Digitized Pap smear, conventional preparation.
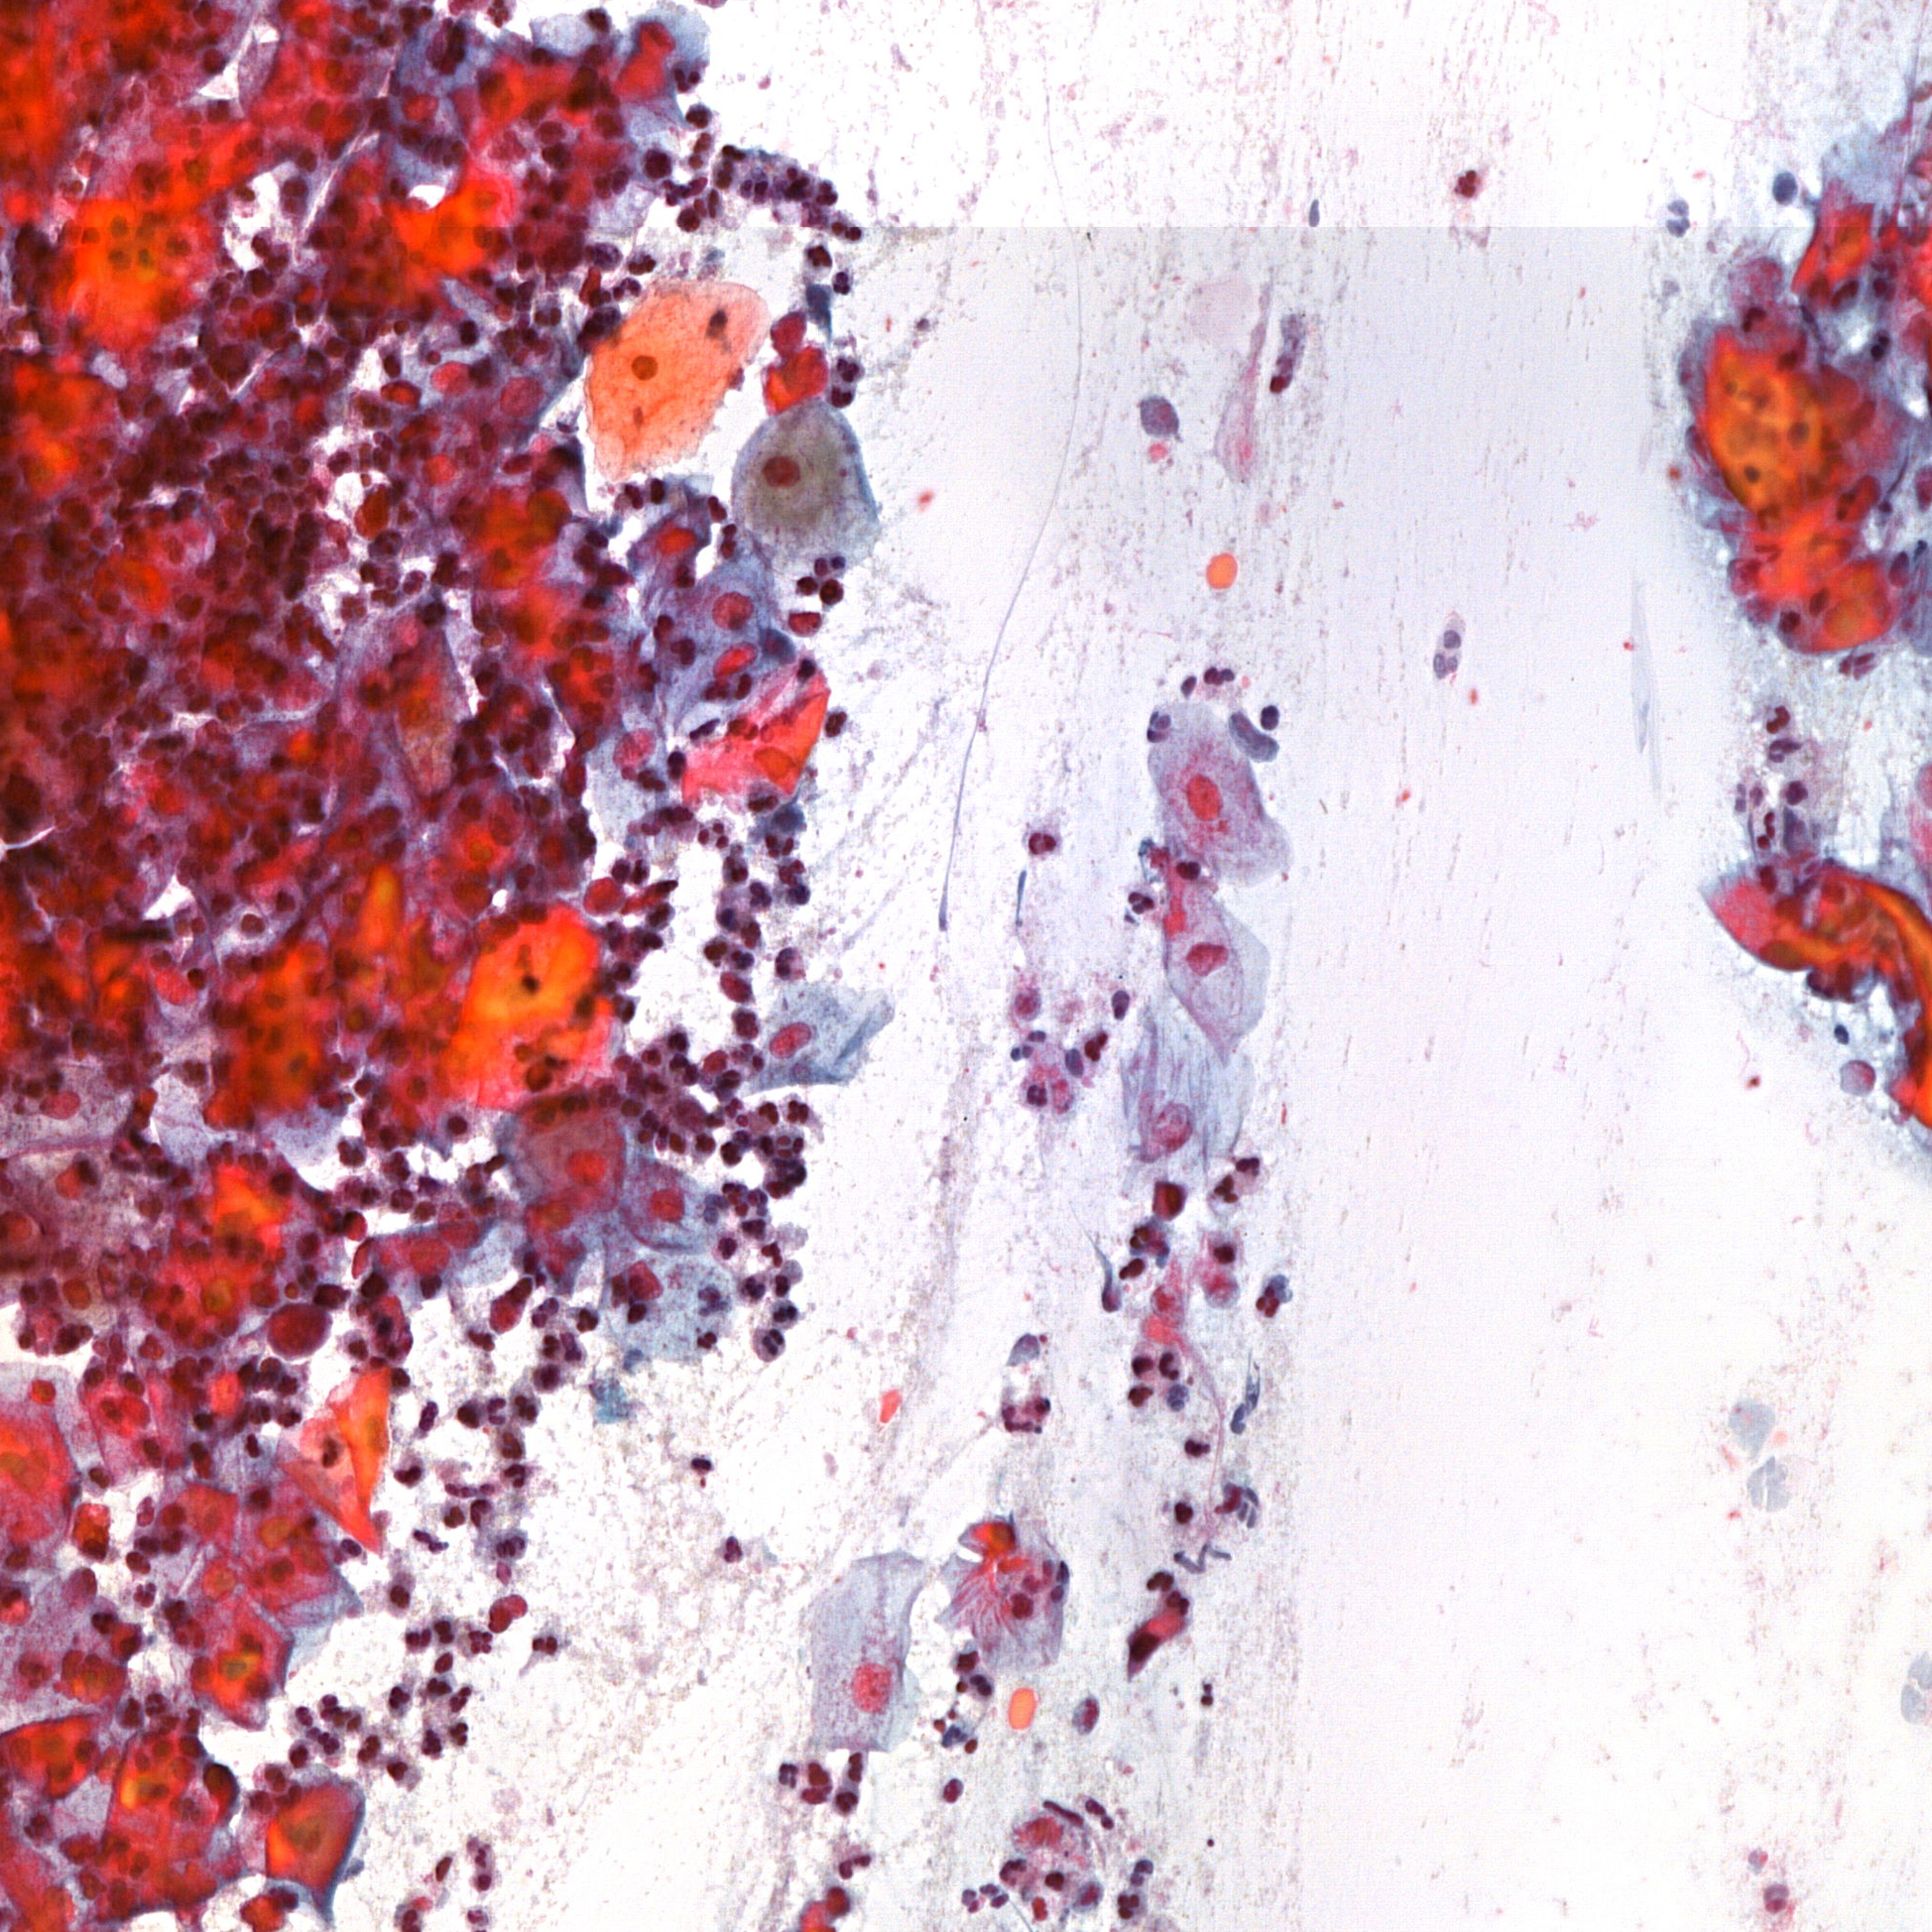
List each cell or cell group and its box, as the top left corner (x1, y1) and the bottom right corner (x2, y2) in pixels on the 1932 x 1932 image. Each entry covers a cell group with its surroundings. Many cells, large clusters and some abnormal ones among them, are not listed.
1. Not interpretable: x1=217, y1=0, x2=720, y2=404
2. Abnormal cells (epithelial cell abnormality): x1=587, y1=604, x2=926, y2=902
3. Not interpretable: x1=1642, y1=789, x2=1931, y2=1123
4. Not interpretable: x1=0, y1=754, x2=162, y2=1219